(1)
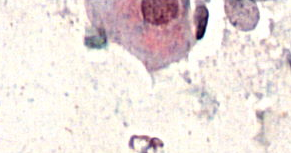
Conventional Pap smear, Papanicolaou stain, scanned with a 20x objective.
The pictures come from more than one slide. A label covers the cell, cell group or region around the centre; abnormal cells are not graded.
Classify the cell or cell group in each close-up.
Interpretation: not suitable for evaluation.
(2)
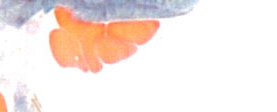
Classified as not suitable for evaluation.
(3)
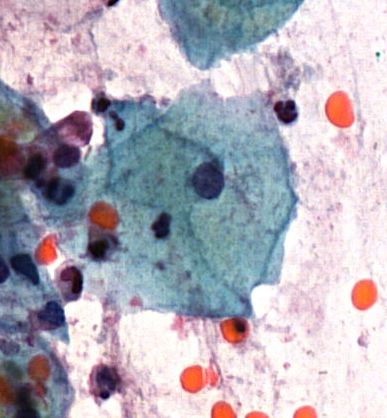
Seen here: normal, NILM.
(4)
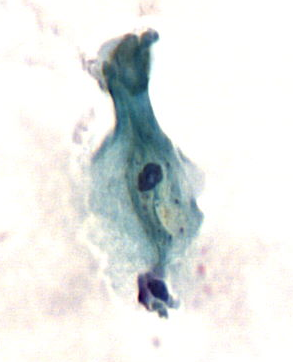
Read as normal, NILM.
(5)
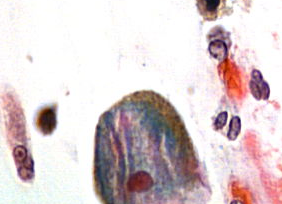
Interpretation: normal, NILM.